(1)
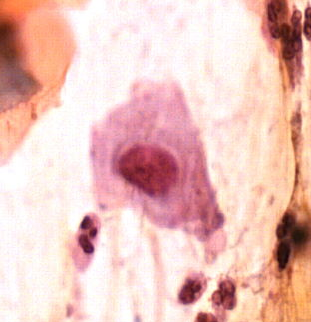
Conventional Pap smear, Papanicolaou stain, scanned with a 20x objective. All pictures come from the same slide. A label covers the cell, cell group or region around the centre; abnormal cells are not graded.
Screening result: abnormal cells (epithelial cell abnormality)
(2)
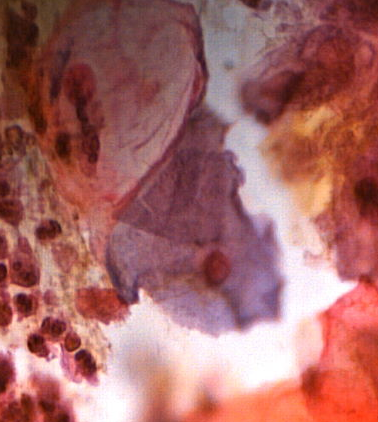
Screening result: normal cells (NILM)
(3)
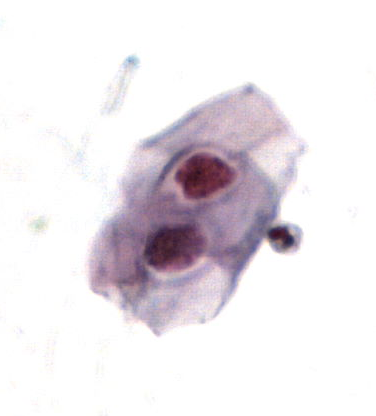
Screening result: abnormal cells (epithelial cell abnormality)
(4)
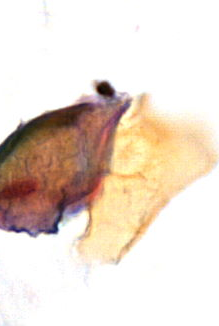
Screening result: normal cells (NILM)